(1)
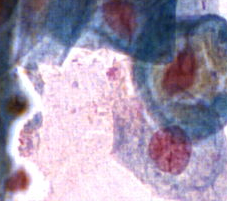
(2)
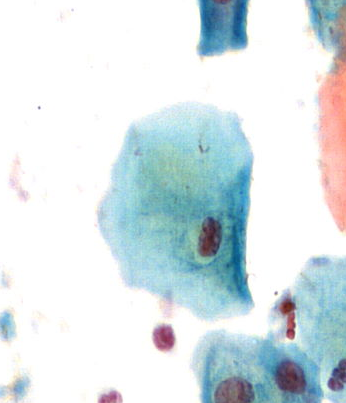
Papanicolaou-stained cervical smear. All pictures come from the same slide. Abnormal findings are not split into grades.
Image 1: epithelial cell abnormality
Image 2: normal cells (NILM)